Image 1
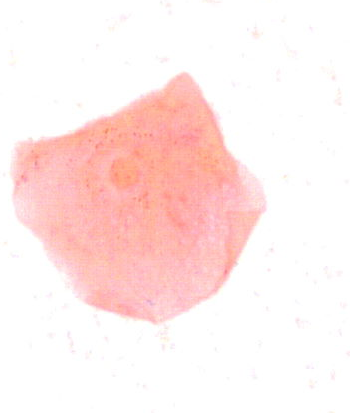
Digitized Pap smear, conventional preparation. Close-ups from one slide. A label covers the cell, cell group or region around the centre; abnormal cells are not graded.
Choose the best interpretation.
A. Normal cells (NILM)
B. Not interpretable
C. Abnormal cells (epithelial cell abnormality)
B. Not interpretable
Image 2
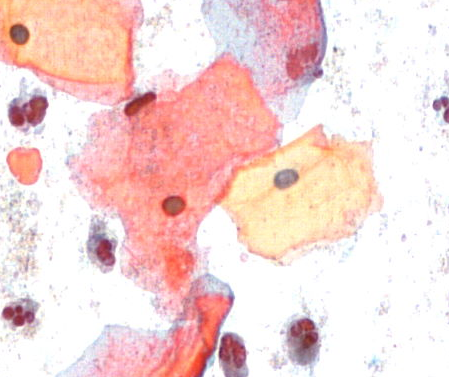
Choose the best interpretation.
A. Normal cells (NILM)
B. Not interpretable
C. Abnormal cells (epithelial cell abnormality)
A. Normal cells (NILM)
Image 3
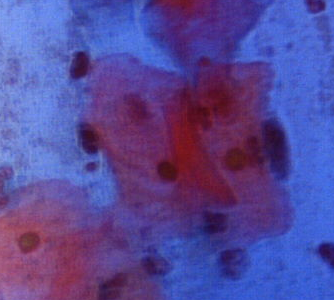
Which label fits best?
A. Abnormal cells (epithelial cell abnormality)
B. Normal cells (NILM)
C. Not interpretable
B. Normal cells (NILM)